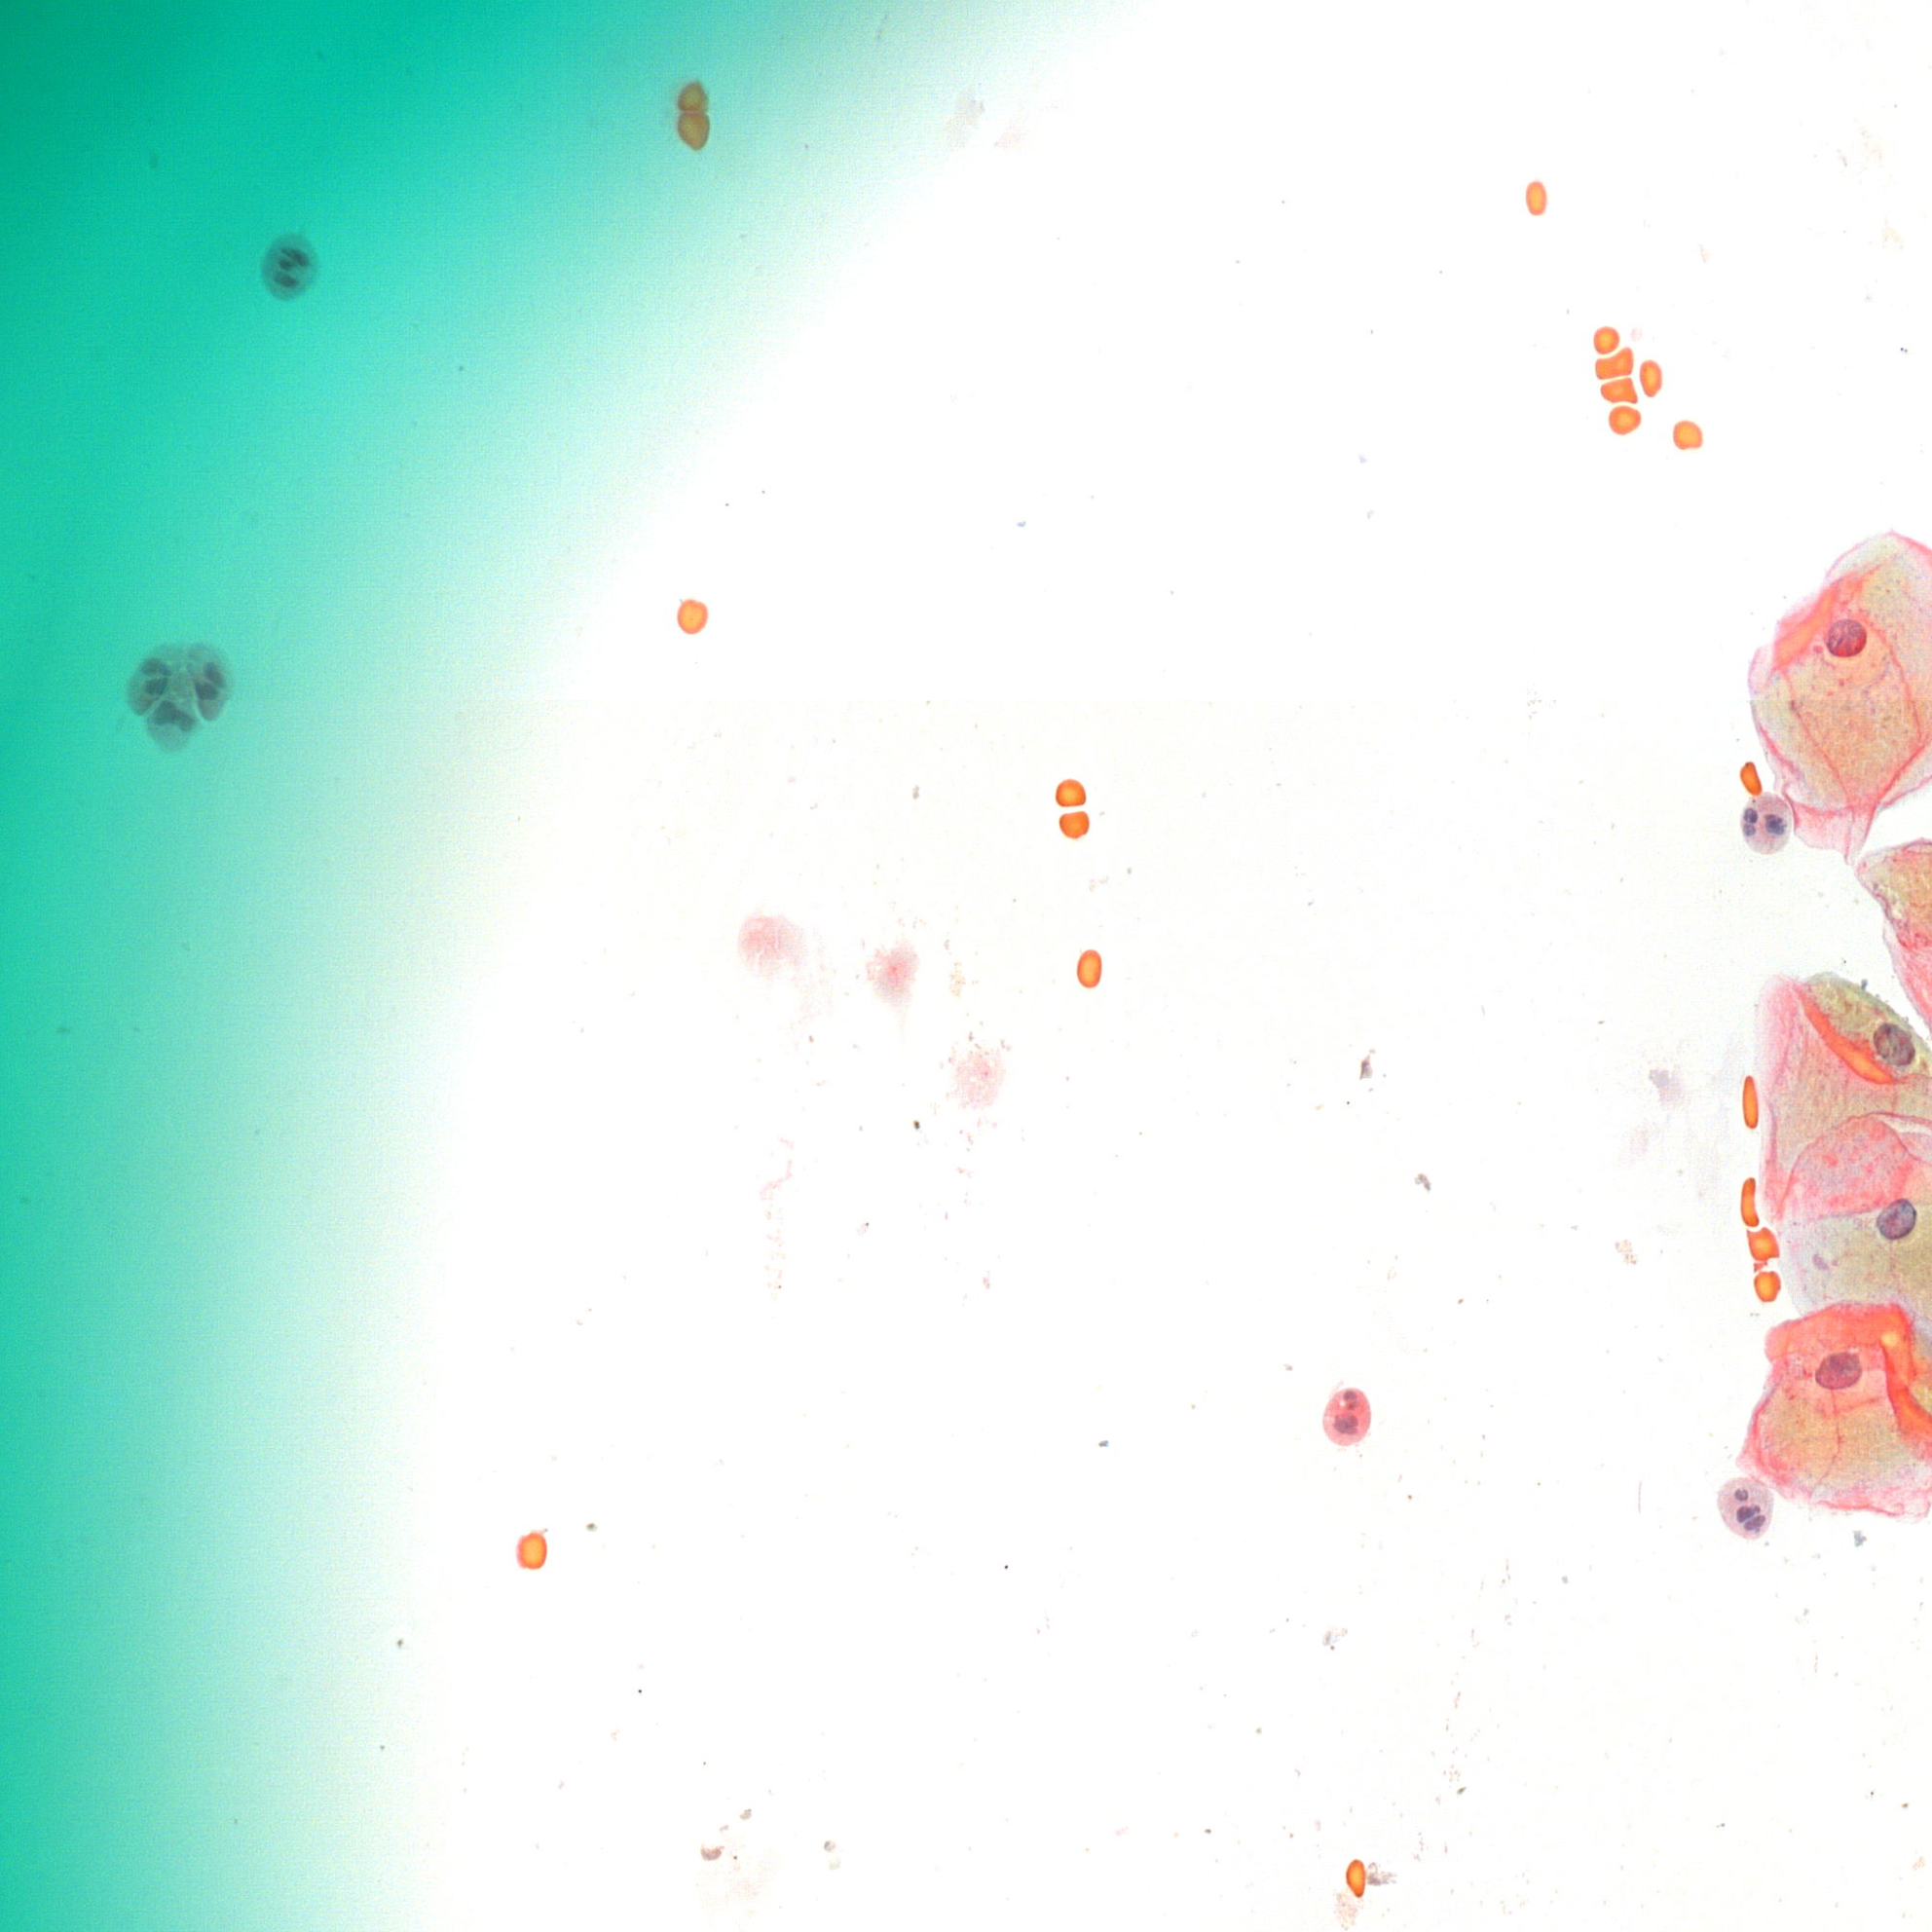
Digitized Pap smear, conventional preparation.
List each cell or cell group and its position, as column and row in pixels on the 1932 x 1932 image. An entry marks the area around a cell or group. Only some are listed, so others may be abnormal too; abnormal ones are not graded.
Epithelial cell abnormality: column 1824, row 1416
Negative for intraepithelial lesion or malignancy (NILM): column 1828, row 691